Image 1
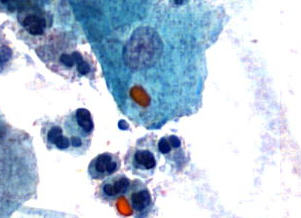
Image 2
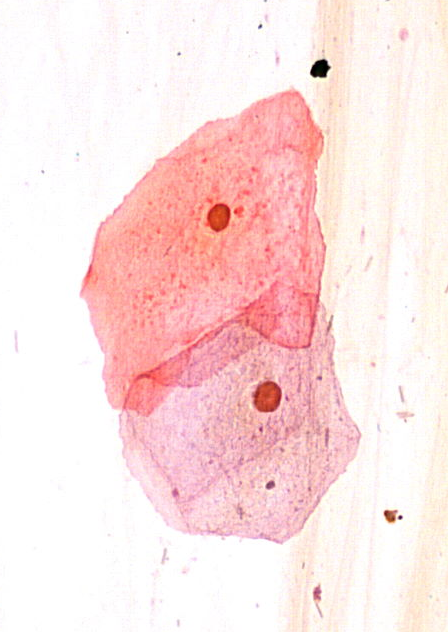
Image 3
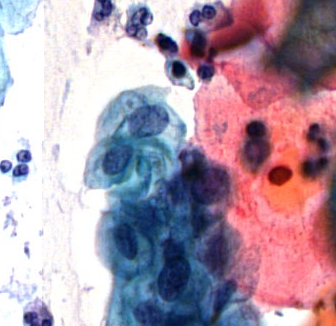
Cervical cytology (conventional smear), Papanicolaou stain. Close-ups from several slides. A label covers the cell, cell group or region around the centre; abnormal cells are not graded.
Image 1: no epithelial abnormality (NILM)
Image 2: no epithelial abnormality (NILM)
Image 3: epithelial cell abnormality